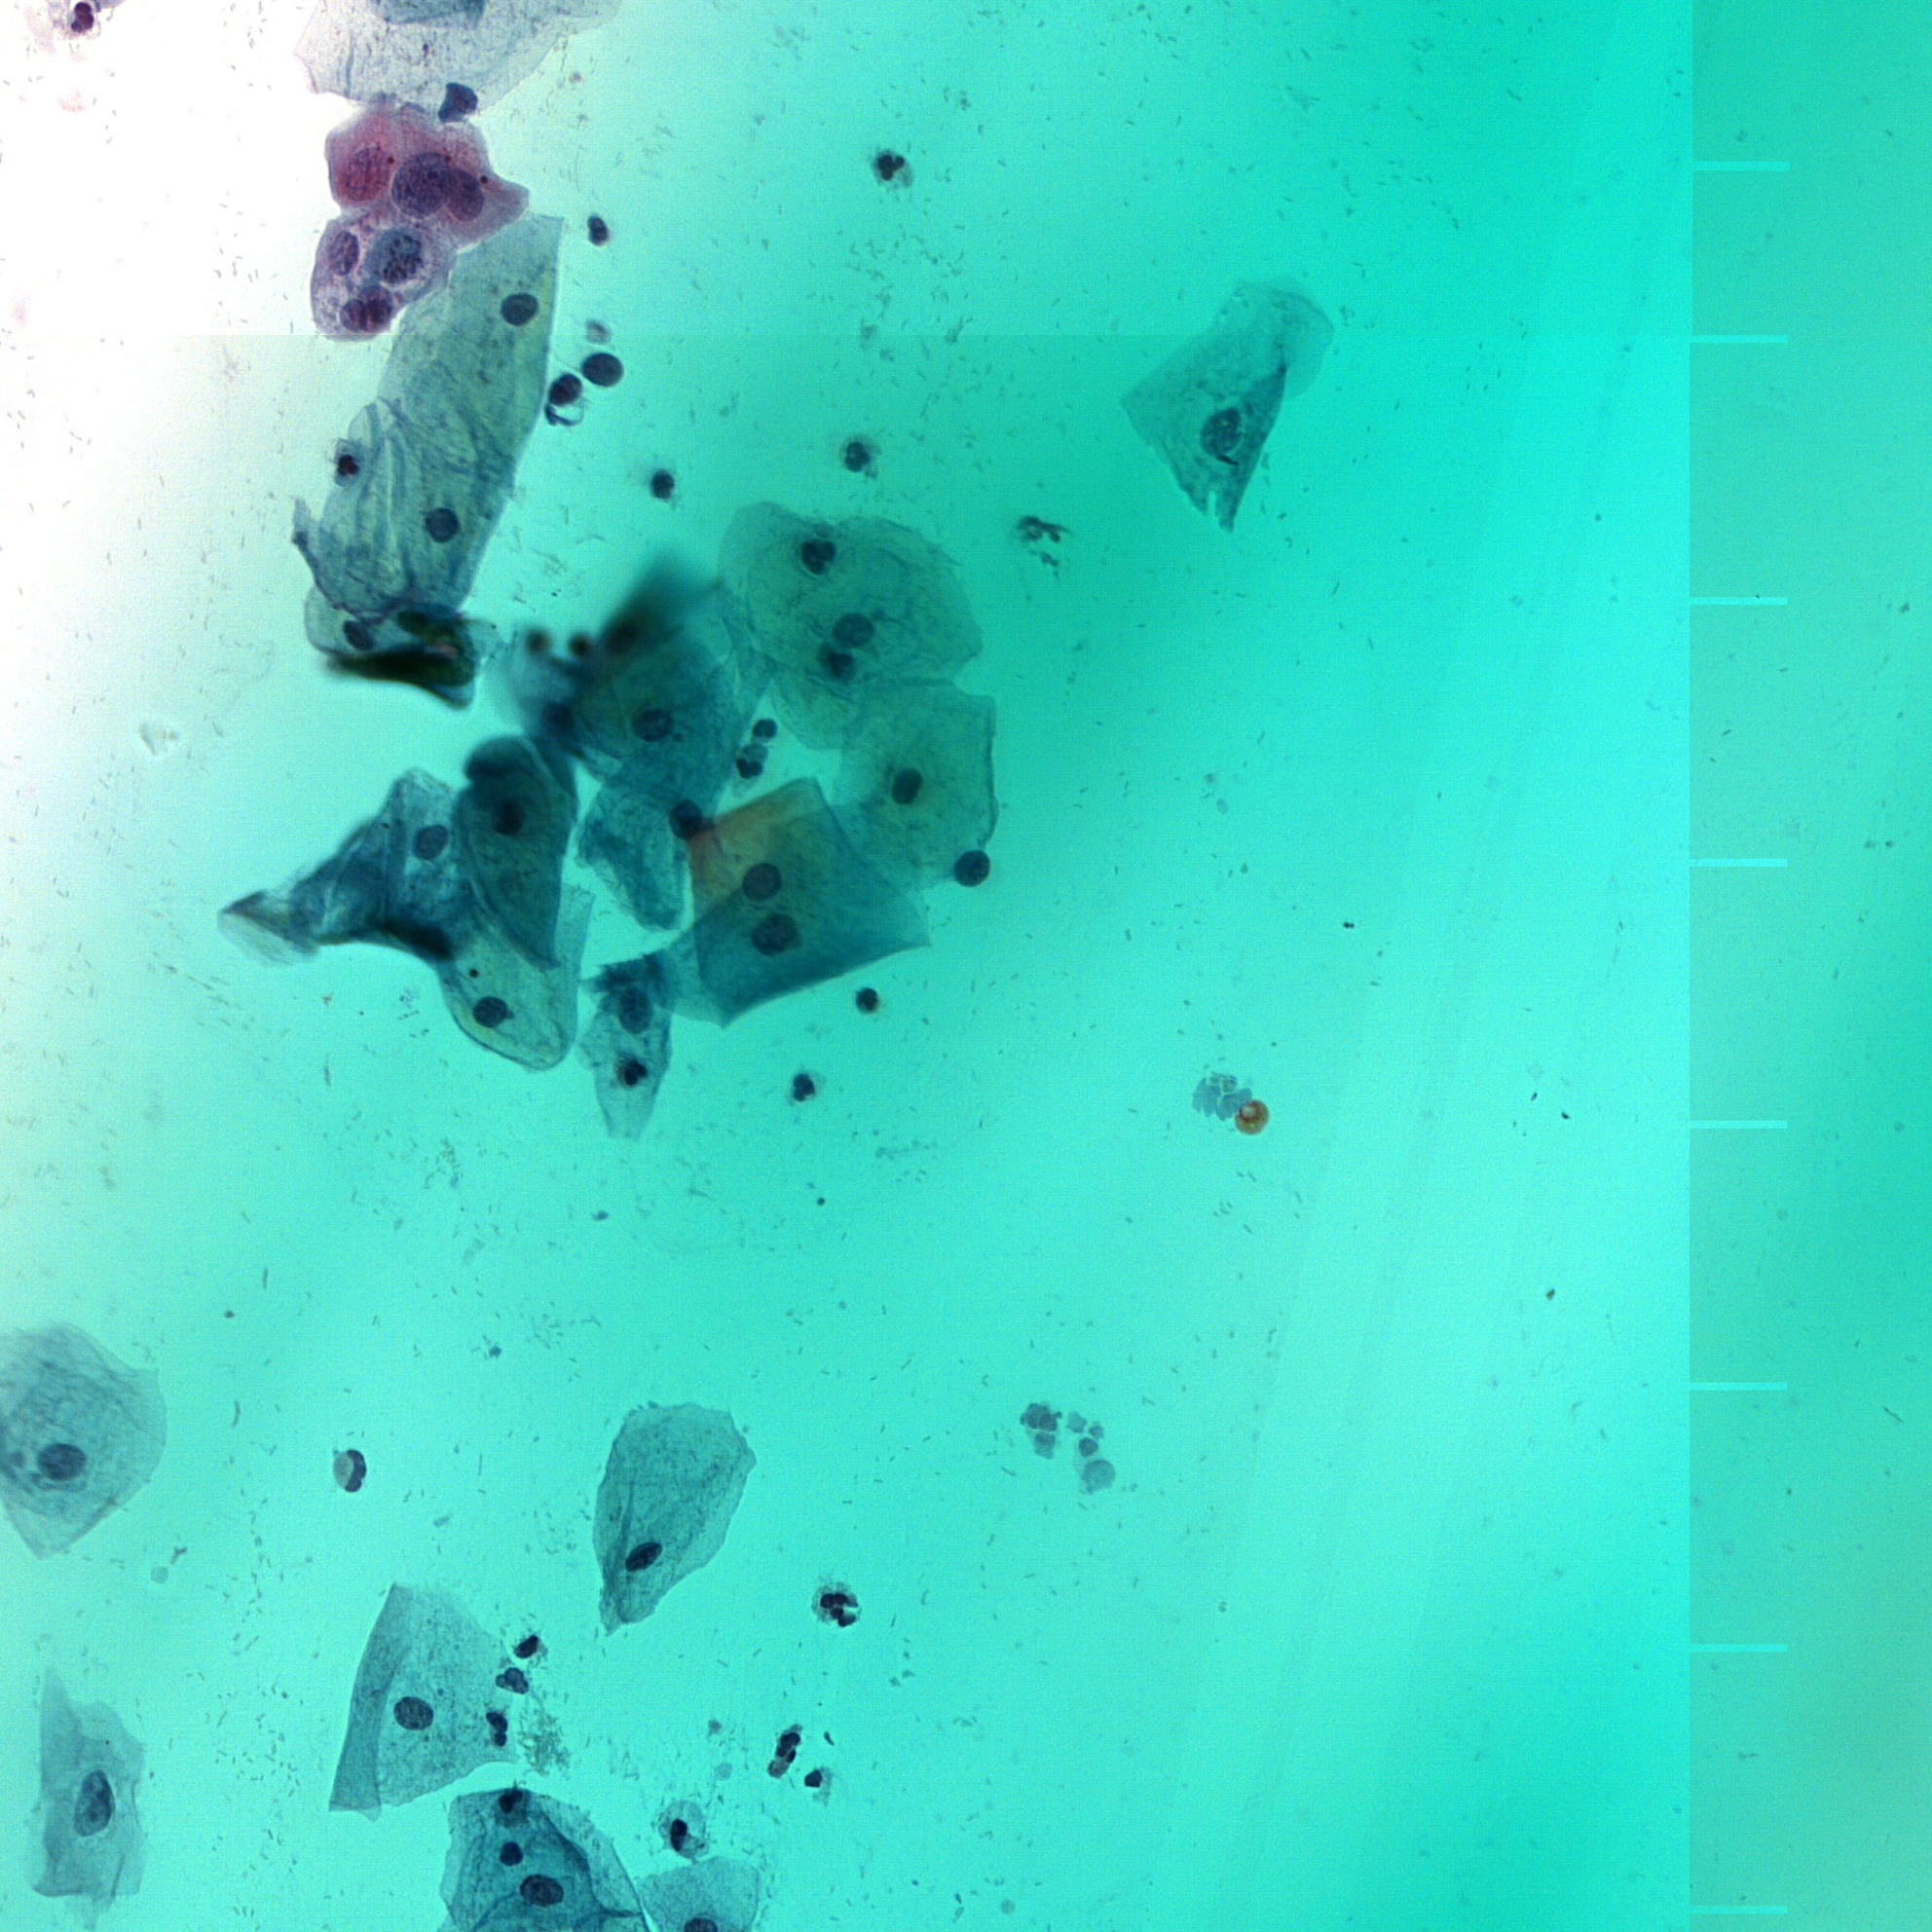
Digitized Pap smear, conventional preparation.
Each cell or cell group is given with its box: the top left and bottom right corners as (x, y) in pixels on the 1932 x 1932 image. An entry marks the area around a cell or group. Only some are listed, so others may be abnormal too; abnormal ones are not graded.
1. Normal, NILM: (569, 640), (883, 910)
2. Normal, NILM: (751, 898), (998, 1116)